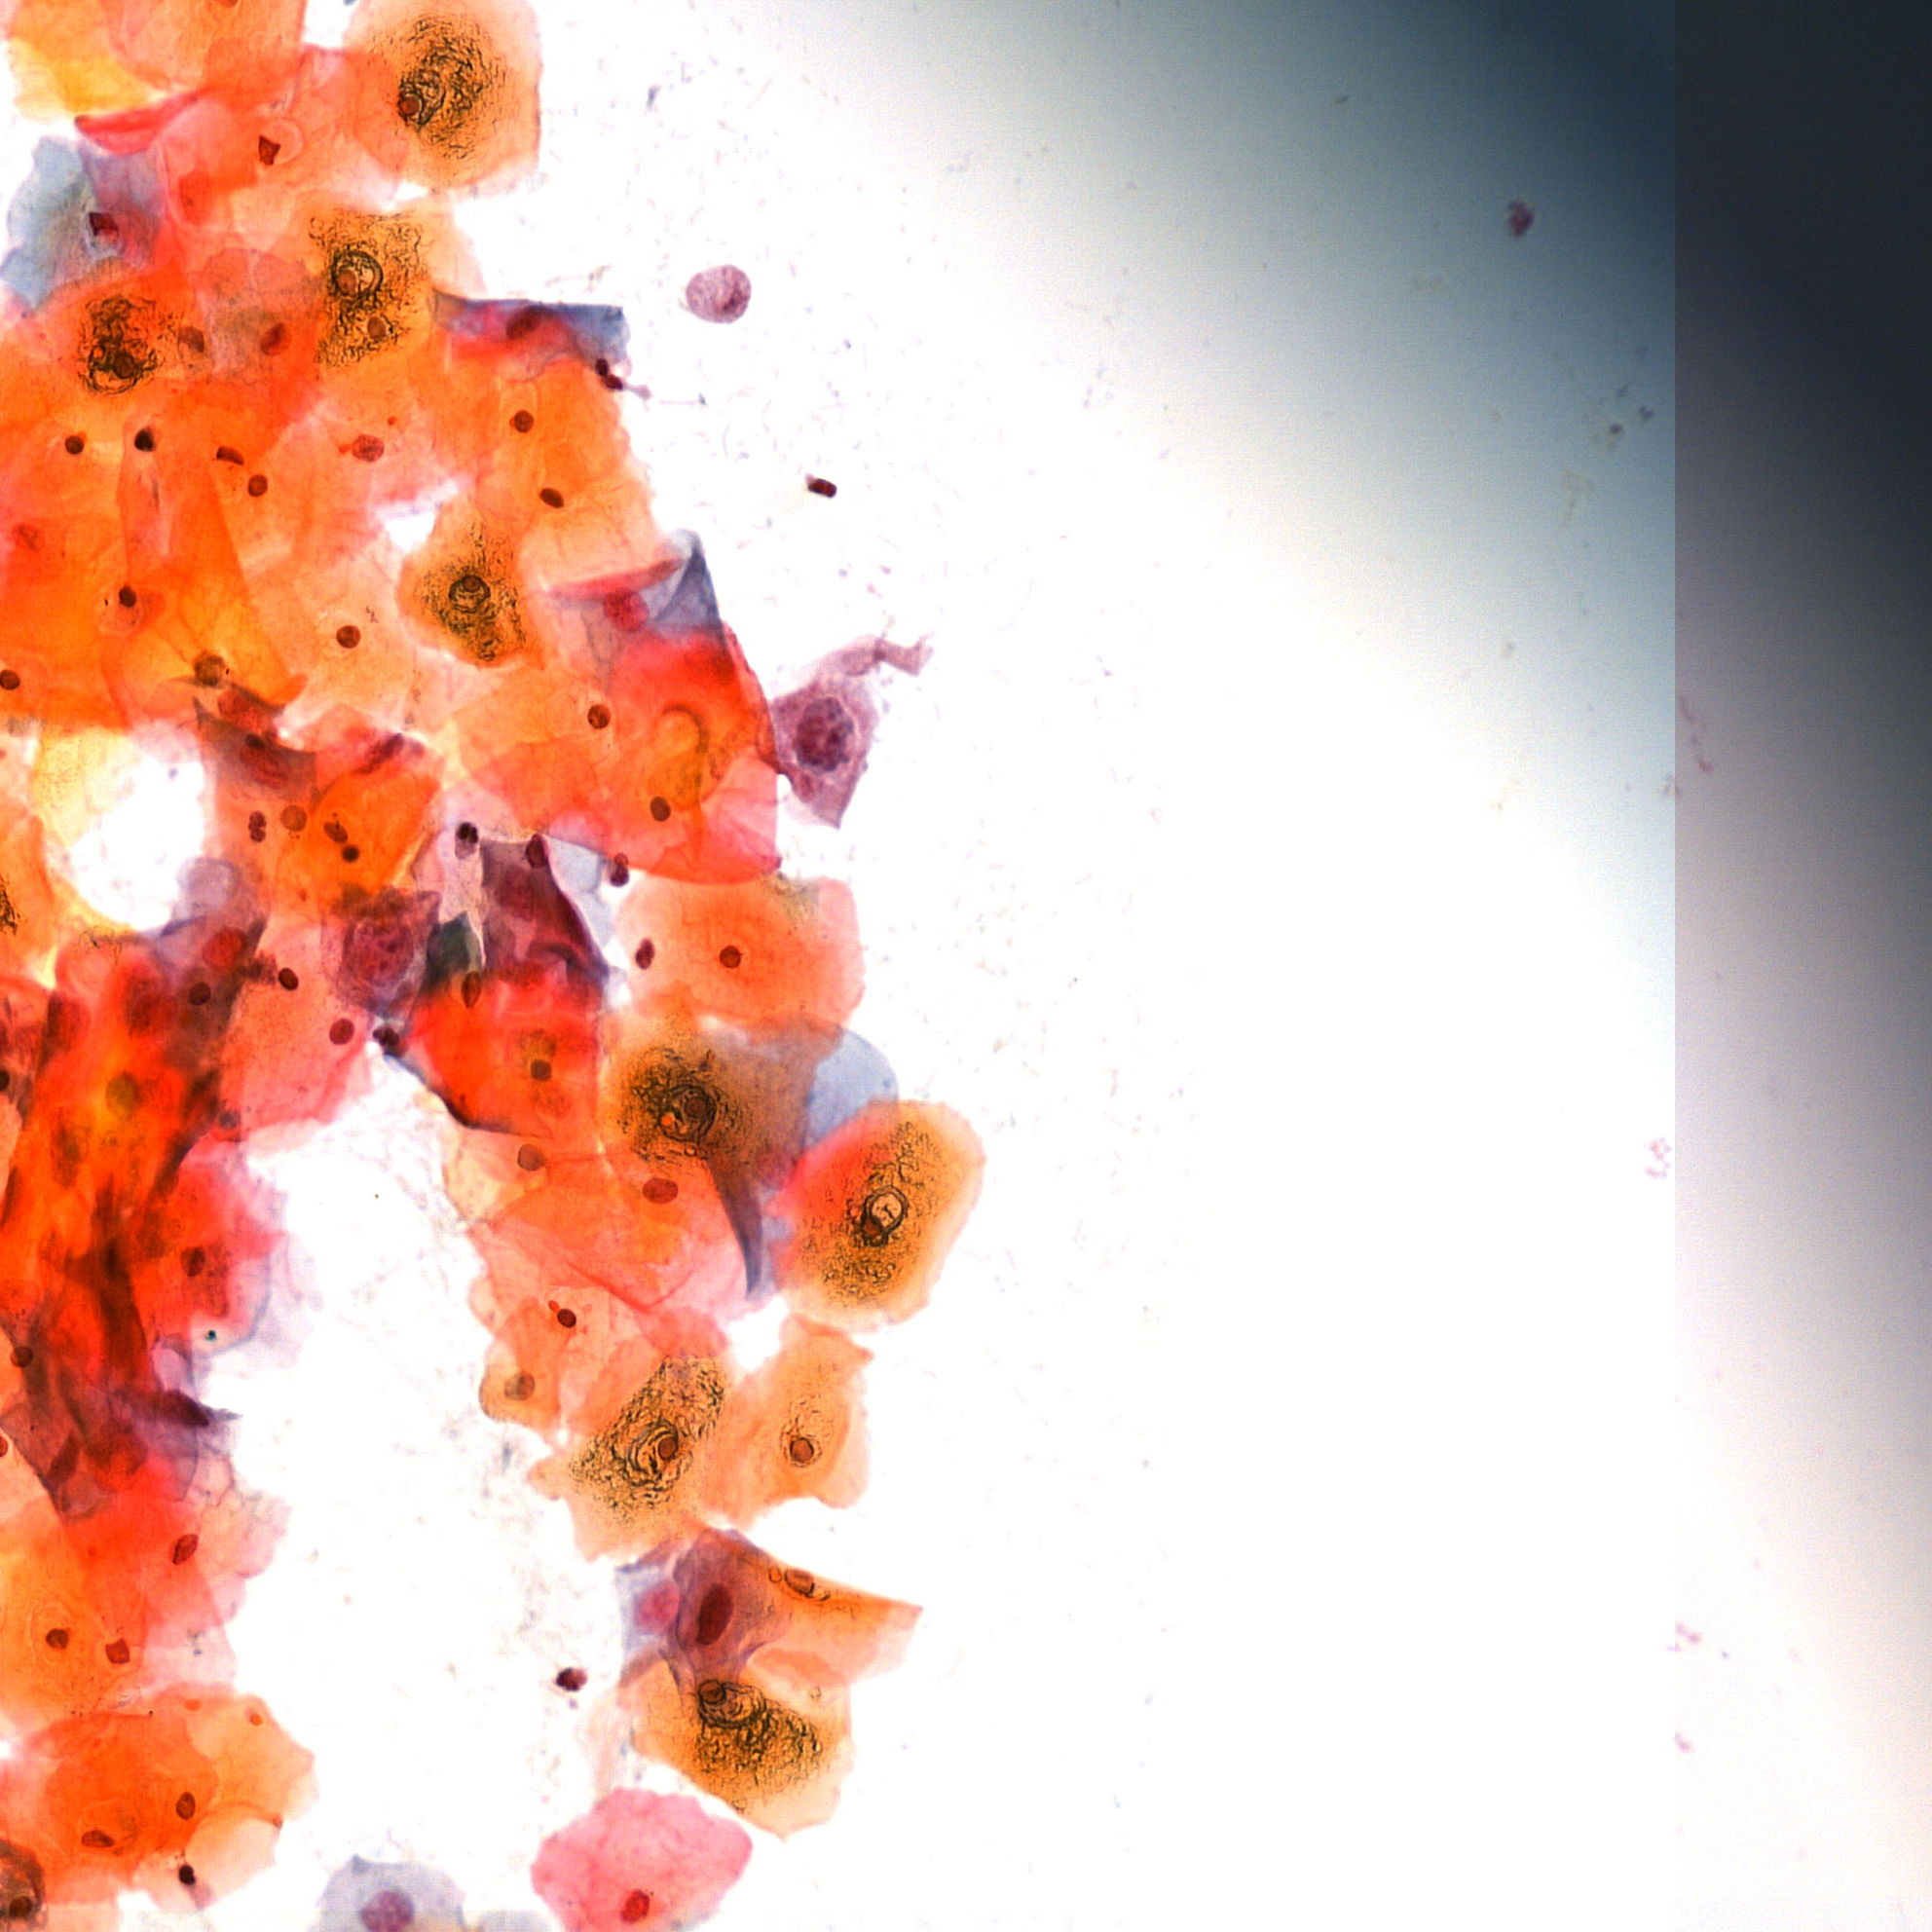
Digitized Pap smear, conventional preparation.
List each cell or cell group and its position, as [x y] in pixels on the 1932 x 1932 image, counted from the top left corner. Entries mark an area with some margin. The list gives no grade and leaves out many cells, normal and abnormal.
Negative for intraepithelial lesion or malignancy (NILM) at [100 229]
Epithelial cell abnormality at [820 746]
Negative for intraepithelial lesion or malignancy (NILM) at [225 903]
Negative for intraepithelial lesion or malignancy (NILM) at [655 1870]